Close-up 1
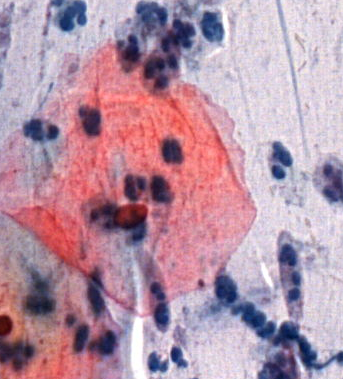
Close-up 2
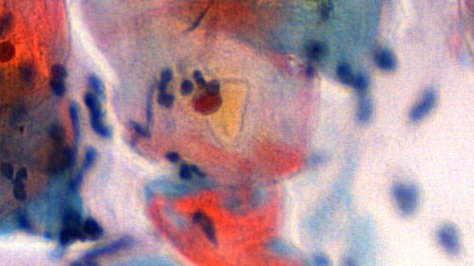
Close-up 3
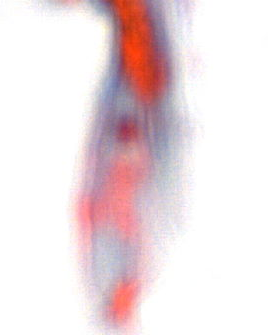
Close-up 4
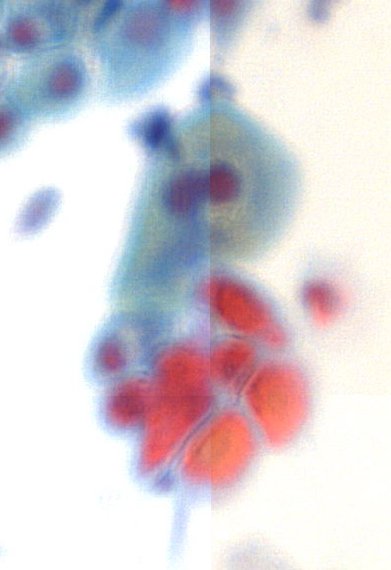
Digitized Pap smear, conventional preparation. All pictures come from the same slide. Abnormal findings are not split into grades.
Close-up 1: negative for intraepithelial lesion or malignancy (NILM)
Close-up 2: unsuitable for assessment
Close-up 3: unsuitable for assessment
Close-up 4: unsuitable for assessment